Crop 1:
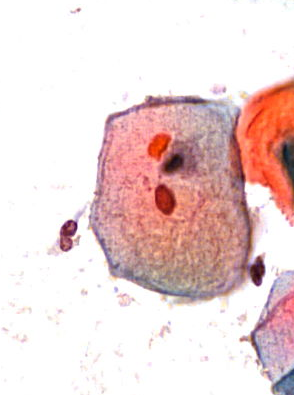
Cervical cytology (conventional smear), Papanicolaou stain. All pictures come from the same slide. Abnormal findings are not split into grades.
Seen here: no epithelial abnormality (NILM).
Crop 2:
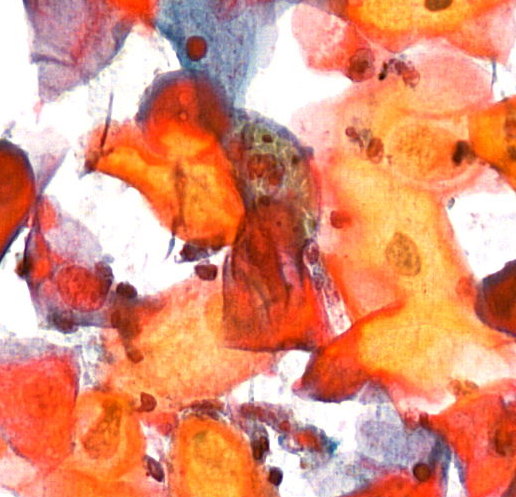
Interpretation: epithelial cell abnormality.
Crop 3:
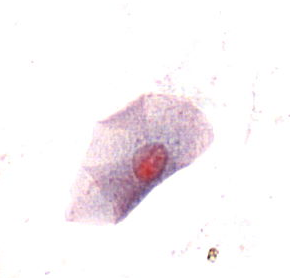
Seen here: no epithelial abnormality (NILM).
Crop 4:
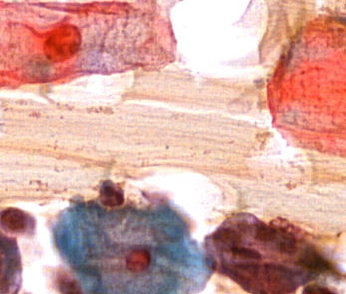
Read as no epithelial abnormality (NILM).
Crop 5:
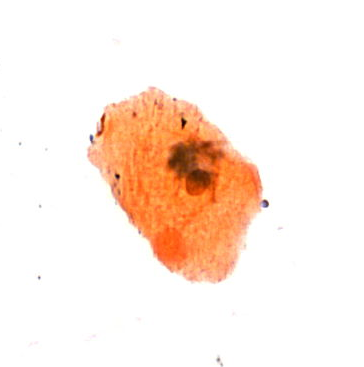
No epithelial abnormality (NILM).
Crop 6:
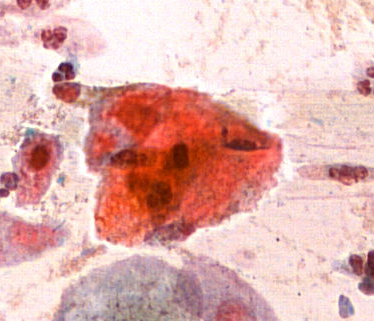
Seen here: no epithelial abnormality (NILM).